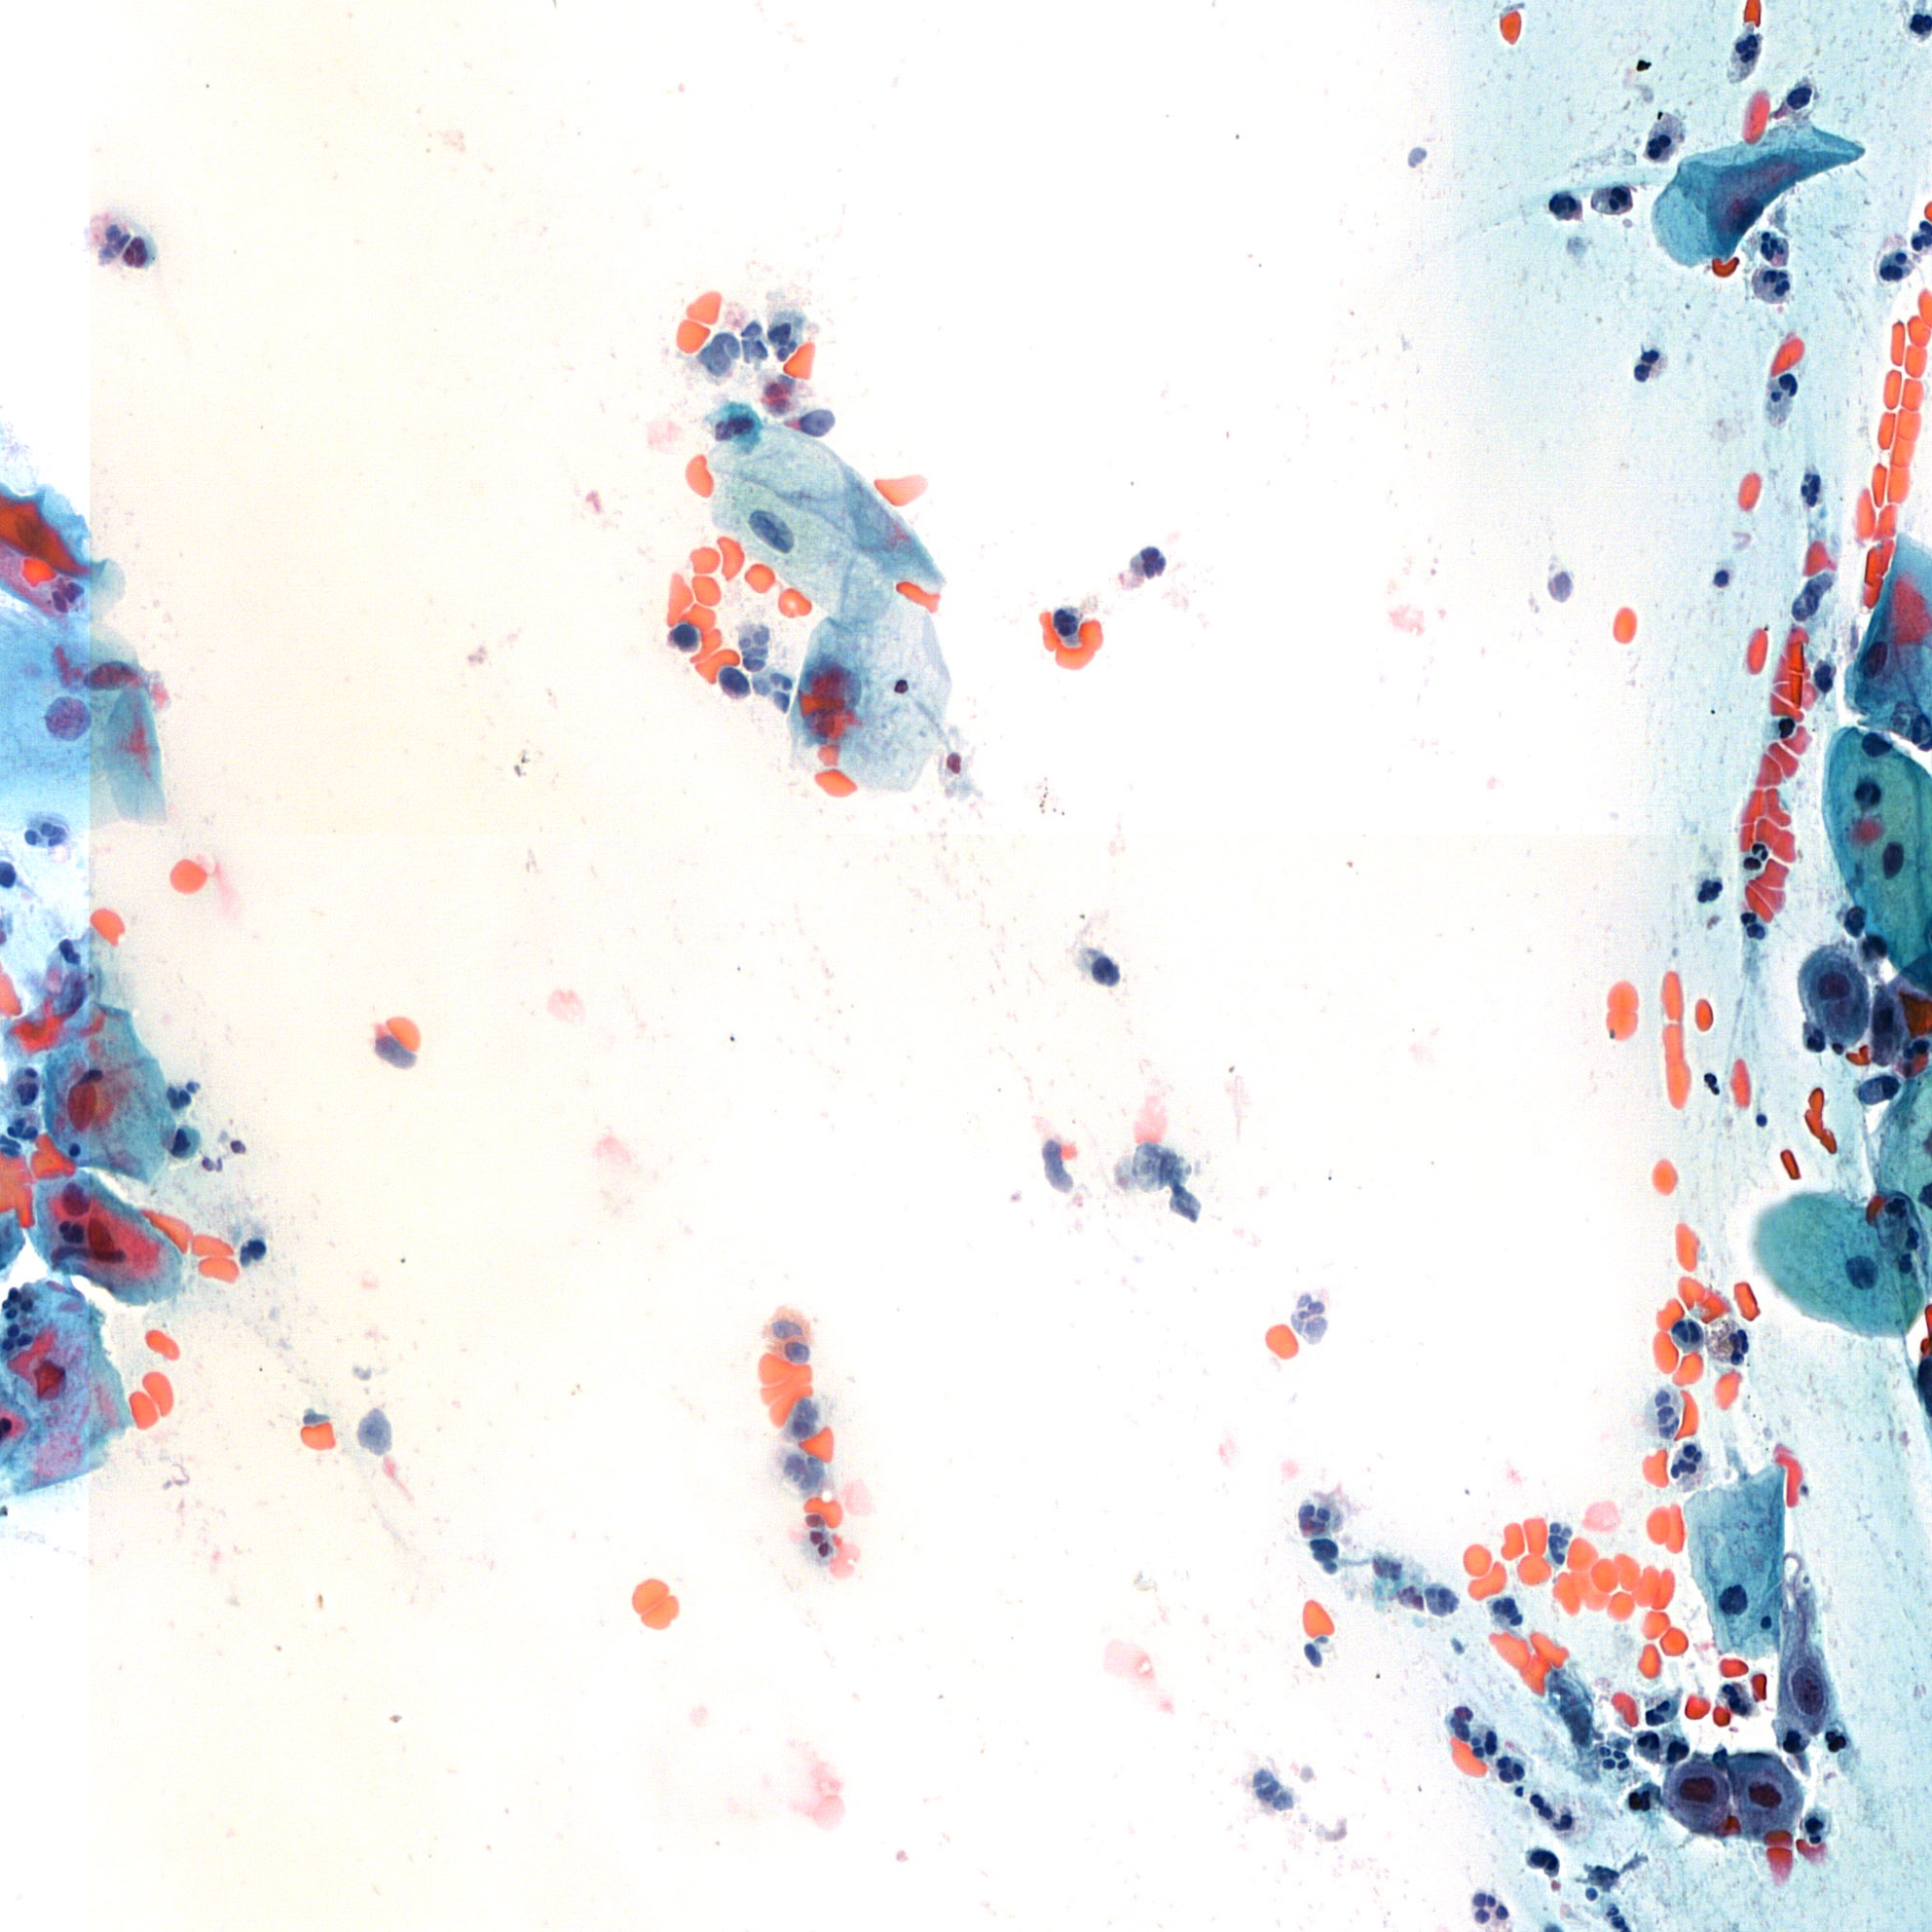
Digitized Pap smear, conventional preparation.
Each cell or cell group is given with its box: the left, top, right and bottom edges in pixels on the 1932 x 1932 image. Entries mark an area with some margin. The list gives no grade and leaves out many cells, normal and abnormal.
- left=1486, top=0, right=1739, bottom=162: epithelial cell abnormality
- left=72, top=1011, right=284, bottom=1227: epithelial cell abnormality
- left=1609, top=1663, right=1899, bottom=1932: epithelial cell abnormality